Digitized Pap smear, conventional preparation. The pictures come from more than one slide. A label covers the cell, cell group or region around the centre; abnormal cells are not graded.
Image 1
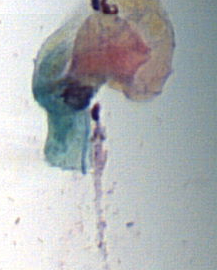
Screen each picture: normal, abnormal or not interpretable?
Seen here: no epithelial abnormality (NILM).
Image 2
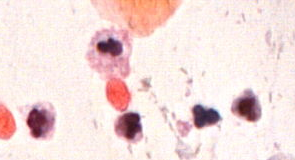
Read as no epithelial abnormality (NILM).
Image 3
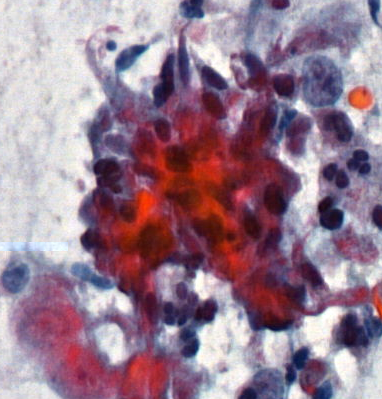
Epithelial cell abnormality.
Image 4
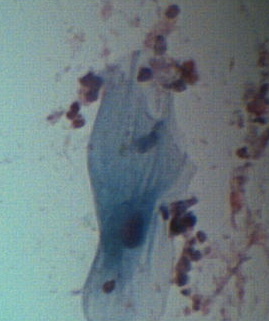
Classified as no epithelial abnormality (NILM).
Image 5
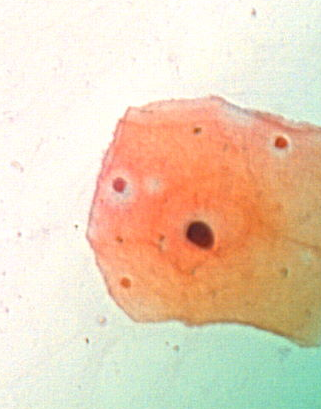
Classified as no epithelial abnormality (NILM).
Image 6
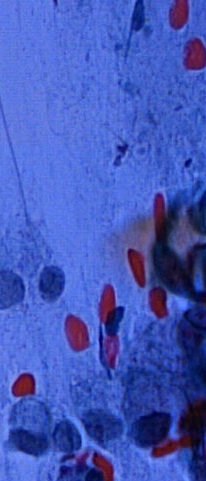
Interpretation: not interpretable.
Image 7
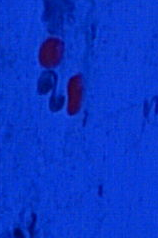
Not interpretable.
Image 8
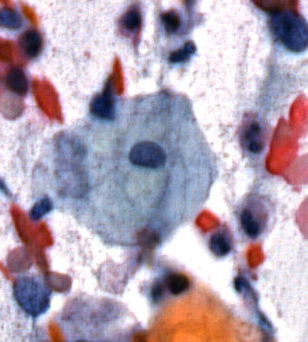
Read as no epithelial abnormality (NILM).